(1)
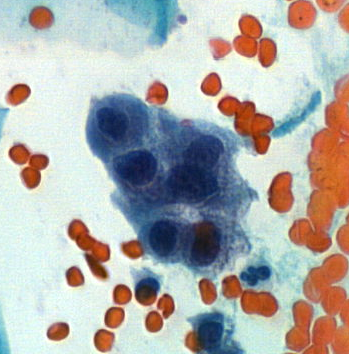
Cervical cytology (conventional smear), Papanicolaou stain.
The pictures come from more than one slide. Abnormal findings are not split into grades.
Screening result: epithelial cell abnormality
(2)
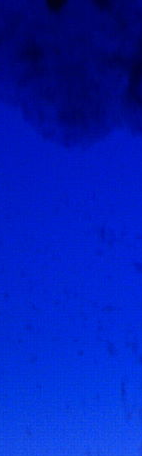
Screening result: not interpretable
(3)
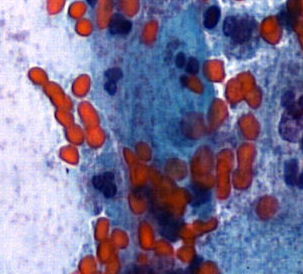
Screening result: not interpretable
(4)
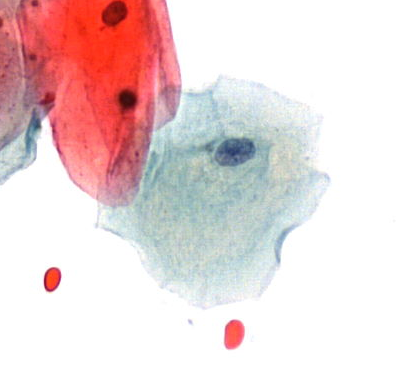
Screening result: no epithelial abnormality (NILM)
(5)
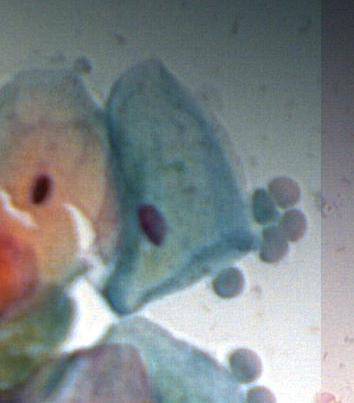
Screening result: not interpretable
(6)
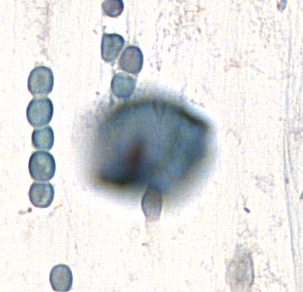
Screening result: not interpretable